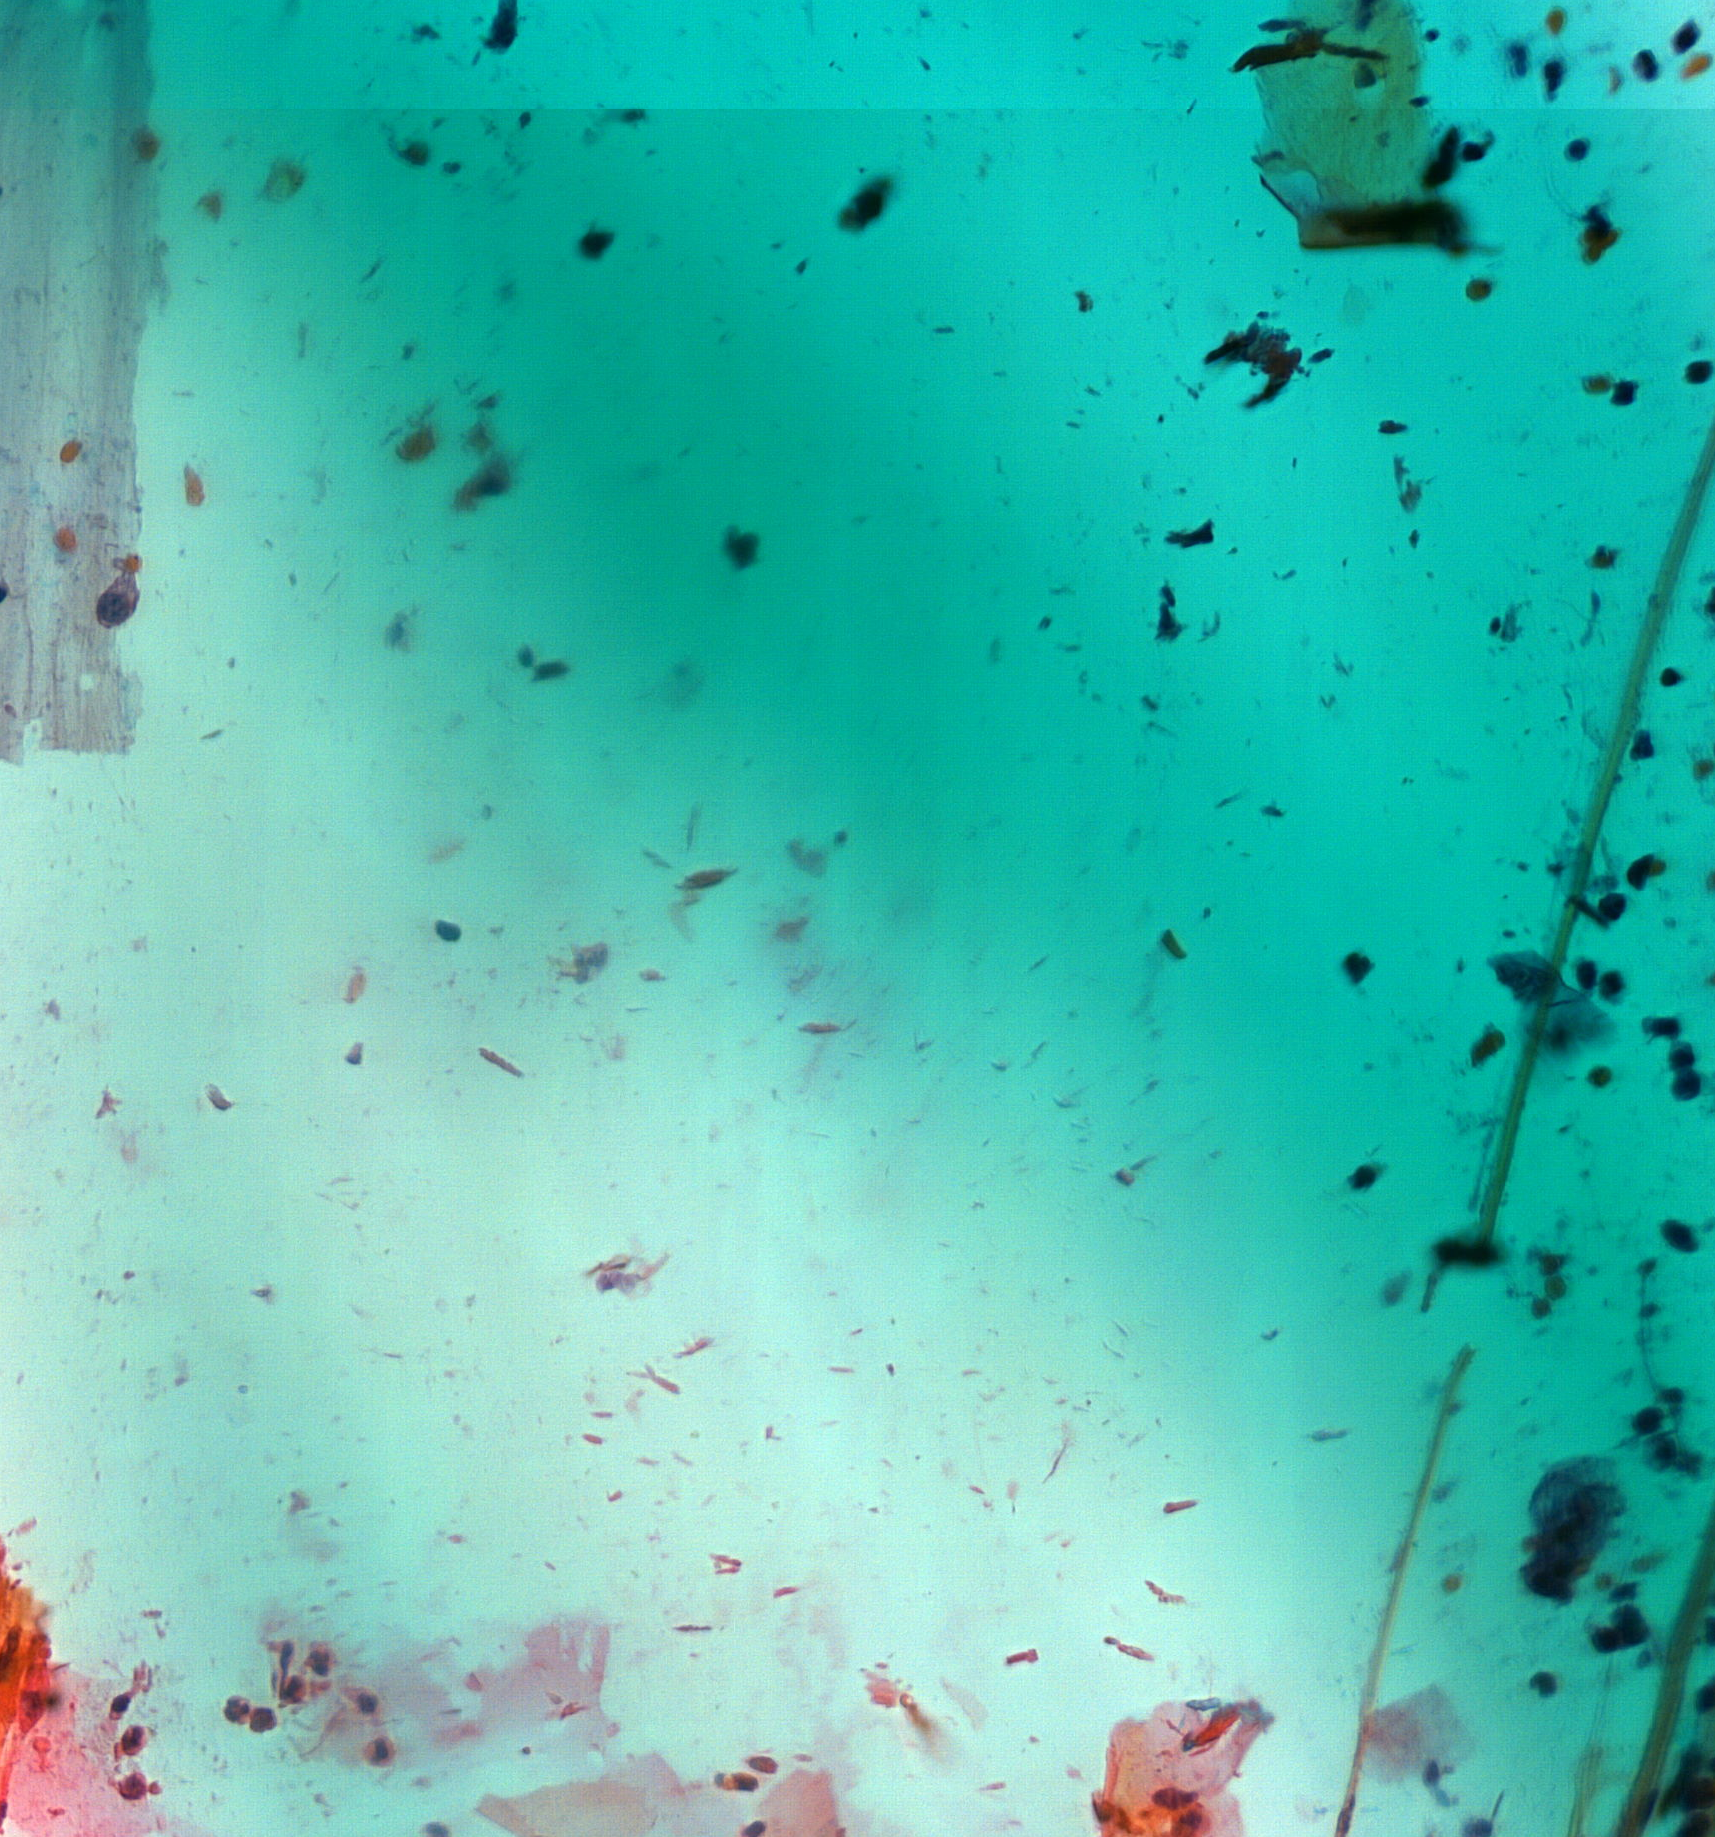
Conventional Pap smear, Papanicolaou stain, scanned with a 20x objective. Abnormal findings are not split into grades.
Classified as not suitable for evaluation.